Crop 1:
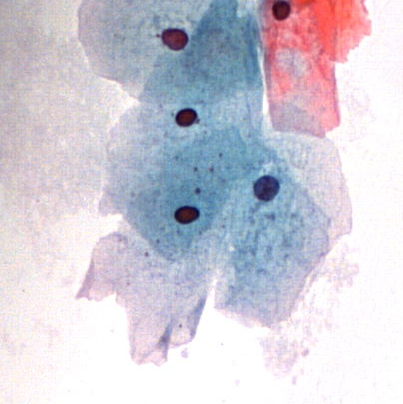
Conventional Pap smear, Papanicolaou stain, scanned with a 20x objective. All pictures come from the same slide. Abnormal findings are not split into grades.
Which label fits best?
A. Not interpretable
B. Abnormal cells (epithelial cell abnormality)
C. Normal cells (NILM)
C. Normal cells (NILM)
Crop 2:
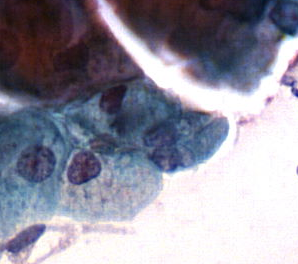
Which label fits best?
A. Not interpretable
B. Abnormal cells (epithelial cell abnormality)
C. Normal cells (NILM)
B. Abnormal cells (epithelial cell abnormality)
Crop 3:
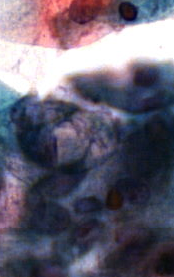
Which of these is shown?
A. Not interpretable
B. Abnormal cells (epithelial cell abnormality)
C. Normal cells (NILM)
B. Abnormal cells (epithelial cell abnormality)